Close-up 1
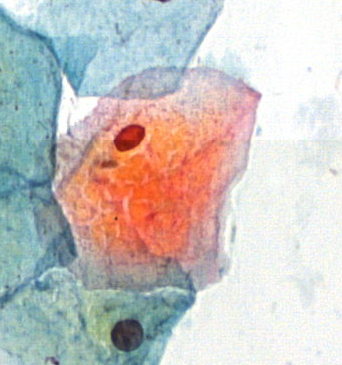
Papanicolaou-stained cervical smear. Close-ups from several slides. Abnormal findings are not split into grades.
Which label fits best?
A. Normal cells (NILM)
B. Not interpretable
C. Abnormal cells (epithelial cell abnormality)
A. Normal cells (NILM)
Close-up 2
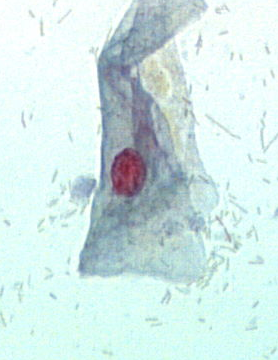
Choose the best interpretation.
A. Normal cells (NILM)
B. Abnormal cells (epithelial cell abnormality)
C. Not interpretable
A. Normal cells (NILM)
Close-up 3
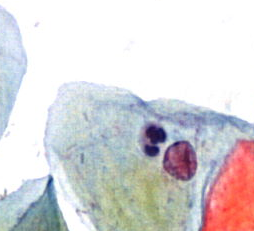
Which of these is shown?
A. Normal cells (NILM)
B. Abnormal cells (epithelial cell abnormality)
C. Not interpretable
A. Normal cells (NILM)